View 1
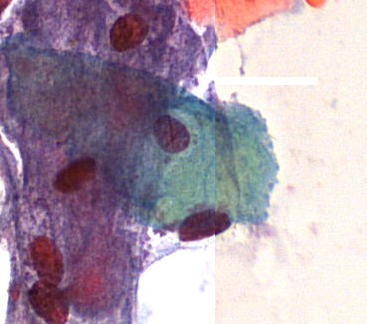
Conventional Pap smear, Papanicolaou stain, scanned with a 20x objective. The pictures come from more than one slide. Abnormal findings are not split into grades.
Interpretation: no epithelial abnormality (NILM).
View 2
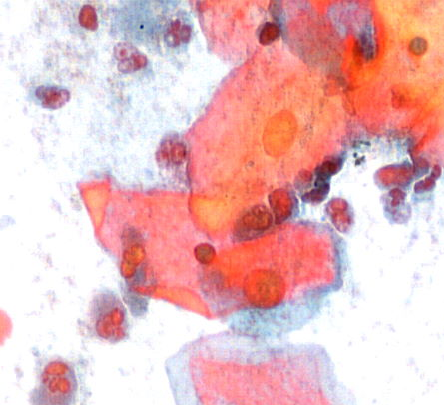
Seen here: no epithelial abnormality (NILM).
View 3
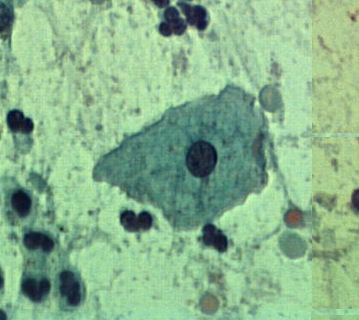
Interpretation: no epithelial abnormality (NILM).
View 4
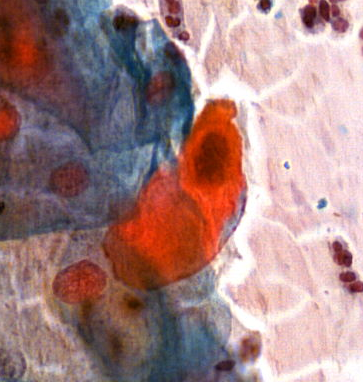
Classified as no epithelial abnormality (NILM).
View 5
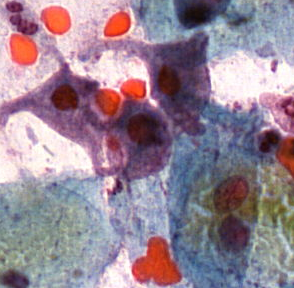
Classified as no epithelial abnormality (NILM).
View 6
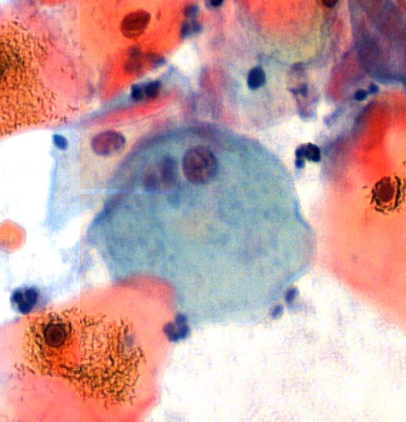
Read as no epithelial abnormality (NILM).